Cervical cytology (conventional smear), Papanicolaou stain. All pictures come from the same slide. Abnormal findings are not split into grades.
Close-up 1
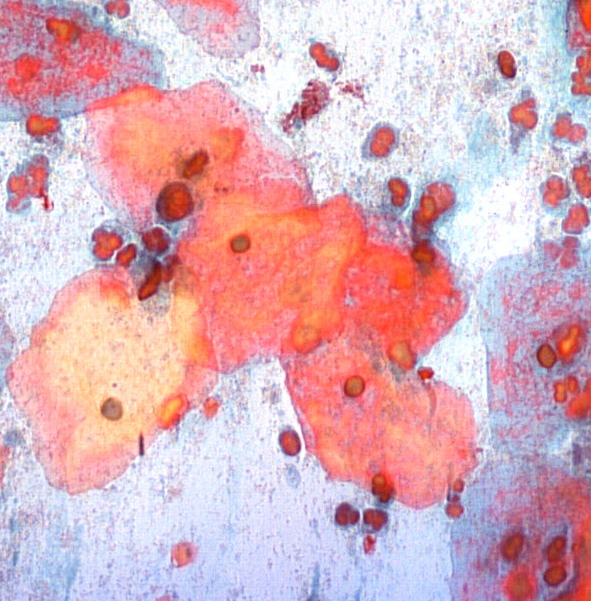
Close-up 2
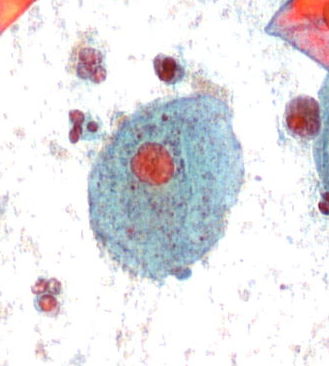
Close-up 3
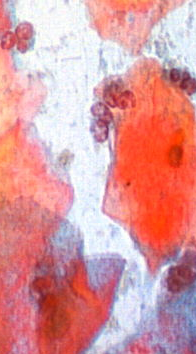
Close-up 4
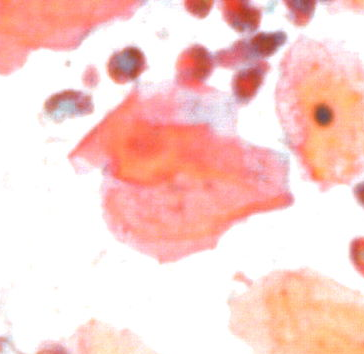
Close-up 1: normal, NILM
Close-up 2: normal, NILM
Close-up 3: not suitable for evaluation
Close-up 4: not suitable for evaluation